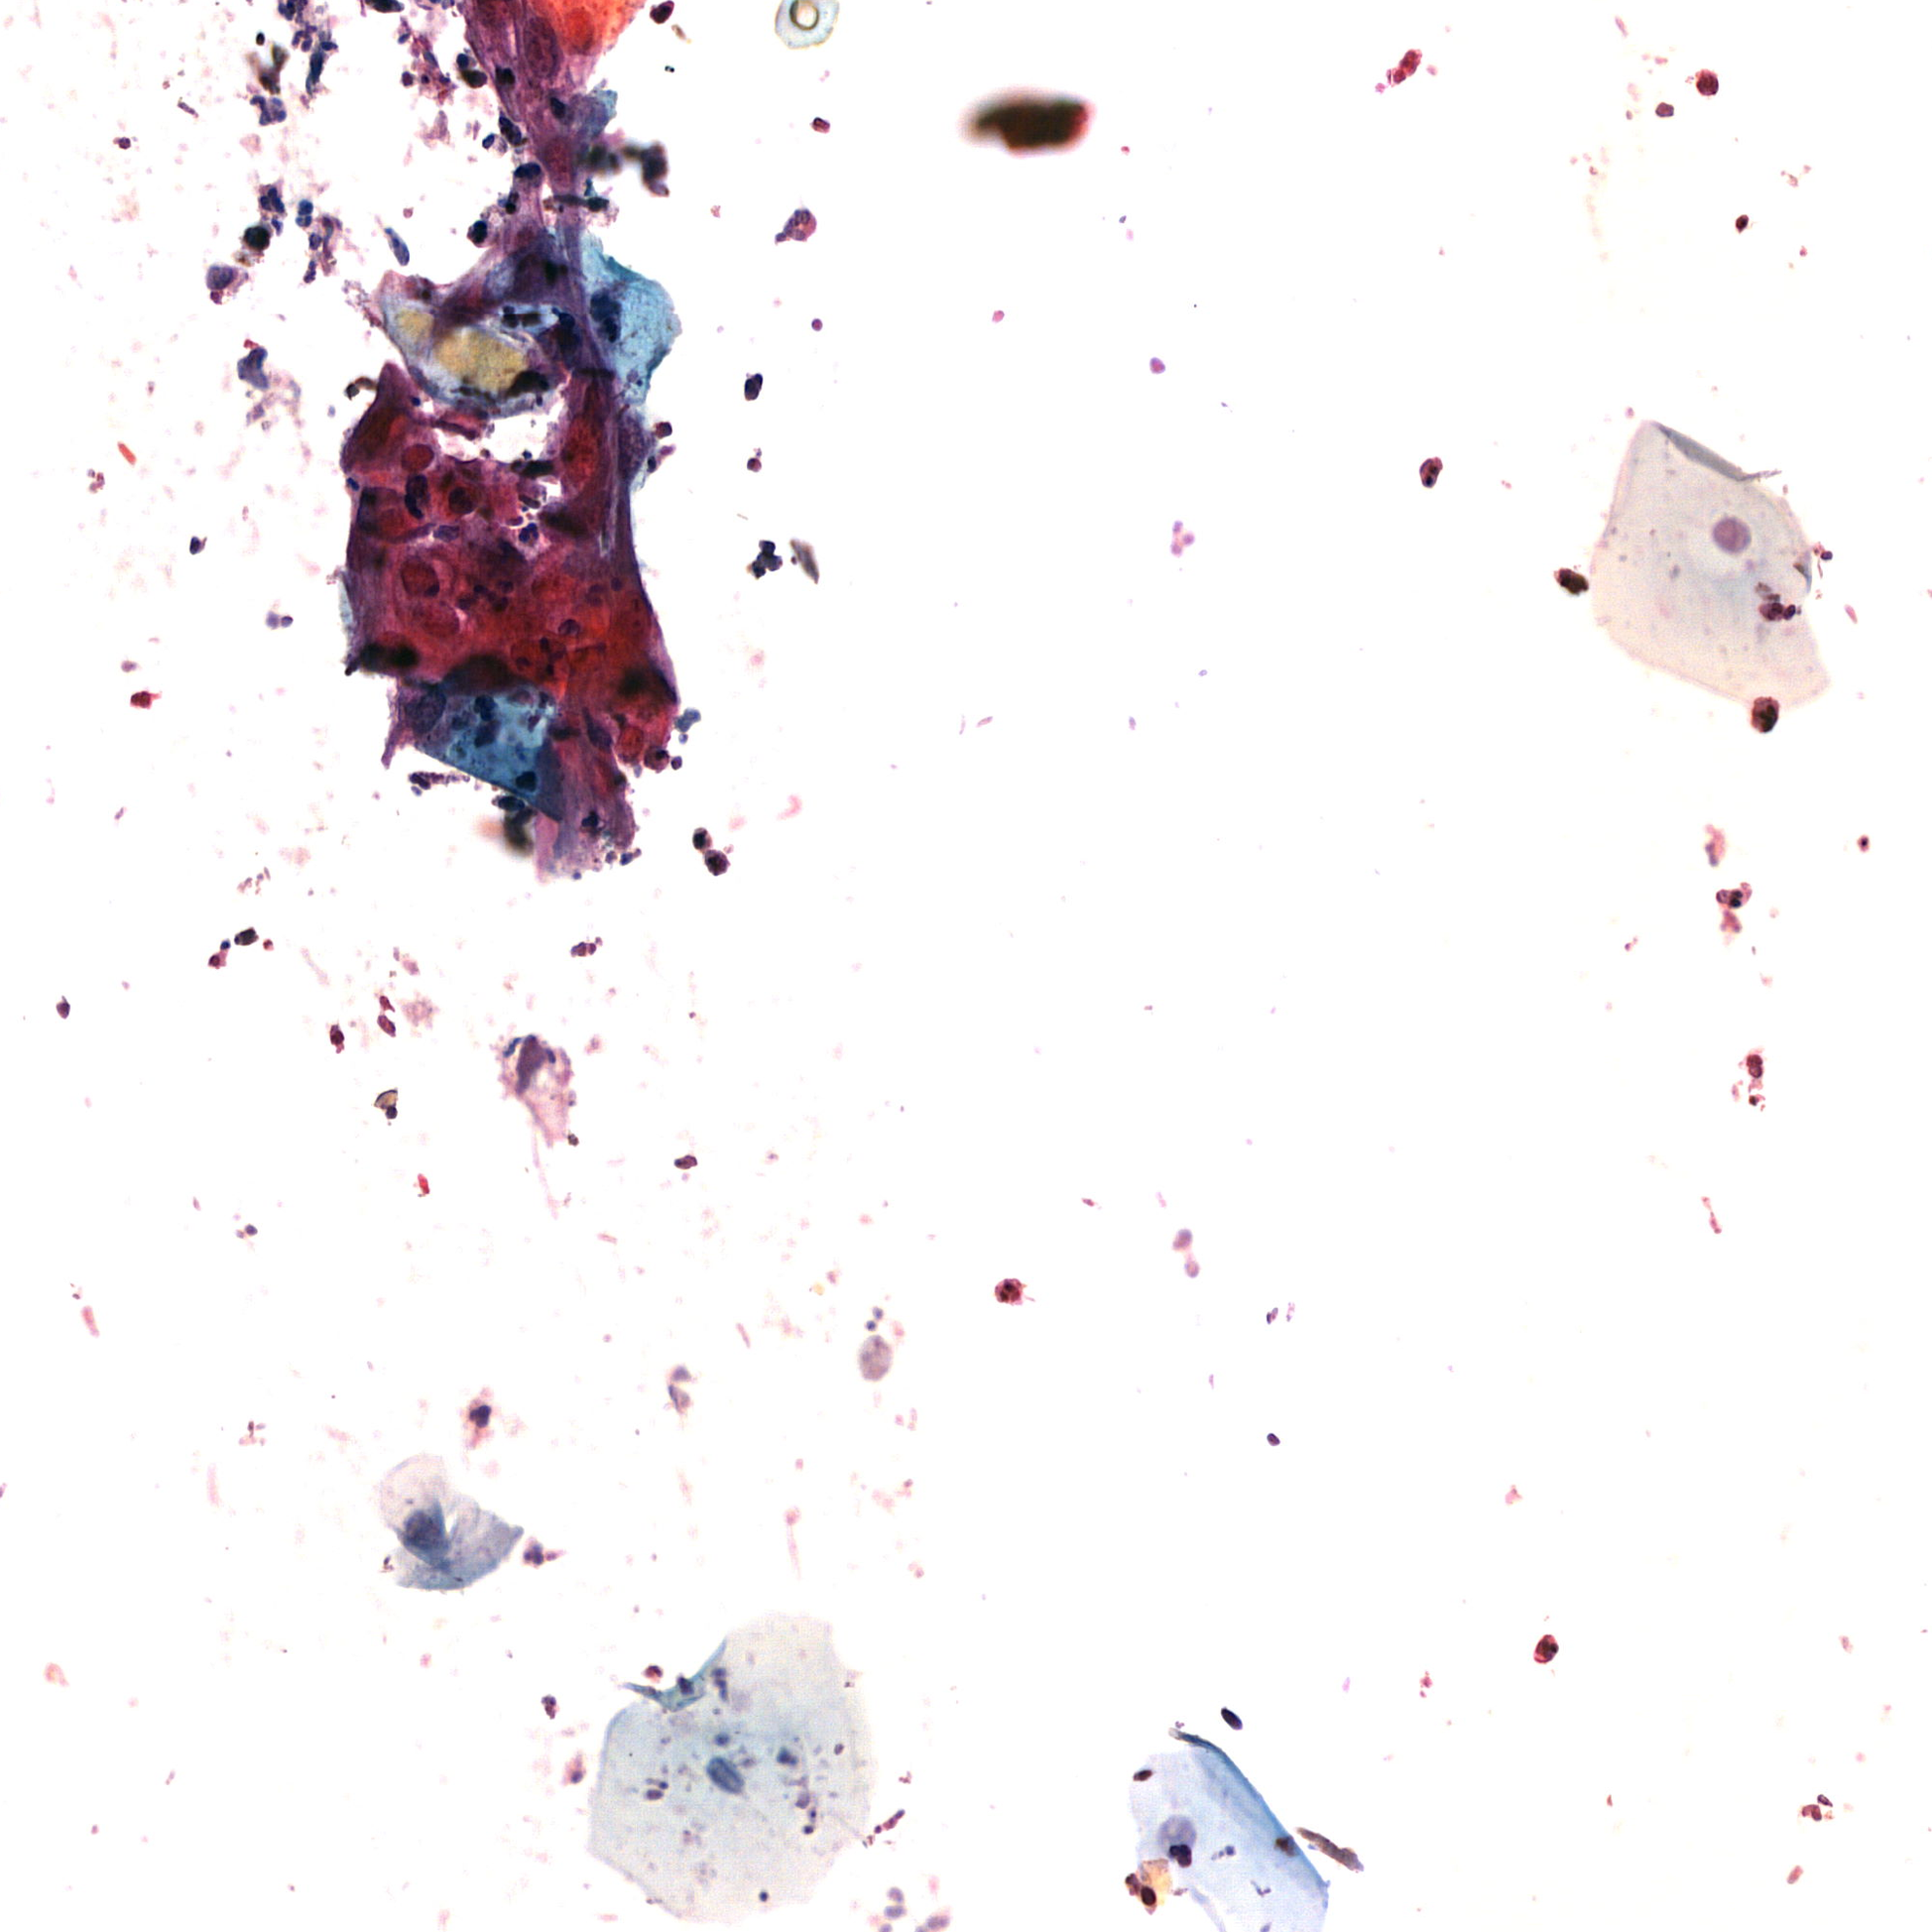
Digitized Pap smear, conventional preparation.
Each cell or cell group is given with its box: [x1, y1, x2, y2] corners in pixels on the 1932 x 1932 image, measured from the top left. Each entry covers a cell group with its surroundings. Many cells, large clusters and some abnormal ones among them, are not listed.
Epithelial cell abnormality: [397, 0, 735, 155]
Negative for intraepithelial lesion or malignancy (NILM): [1497, 341, 1917, 802]; [412, 641, 752, 968]; [1061, 1662, 1383, 1931]